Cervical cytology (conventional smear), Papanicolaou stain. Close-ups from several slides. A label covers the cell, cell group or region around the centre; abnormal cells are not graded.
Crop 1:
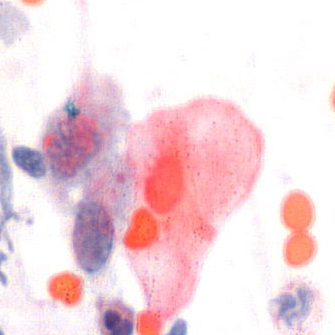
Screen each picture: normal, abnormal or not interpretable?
Interpretation: epithelial cell abnormality.
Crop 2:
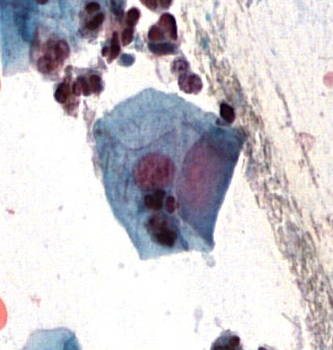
Classified as negative for intraepithelial lesion or malignancy (NILM).